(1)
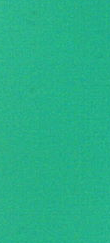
Papanicolaou-stained cervical smear.
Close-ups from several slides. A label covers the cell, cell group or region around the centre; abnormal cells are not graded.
Classified as not interpretable.
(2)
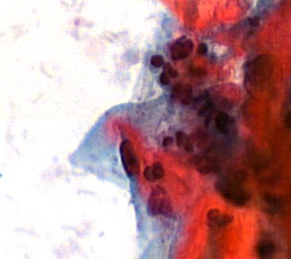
Classified as negative for intraepithelial lesion or malignancy (NILM).
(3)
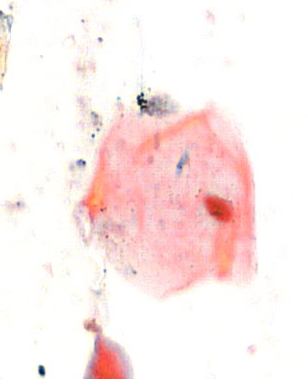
Not interpretable.
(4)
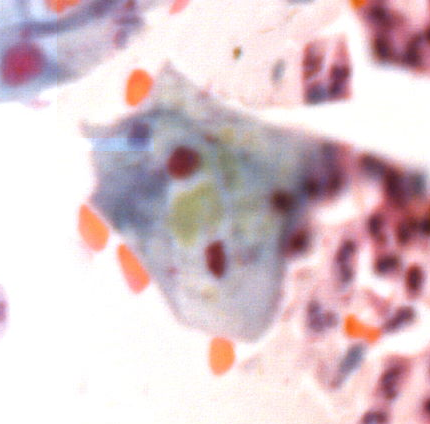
Seen here: not interpretable.
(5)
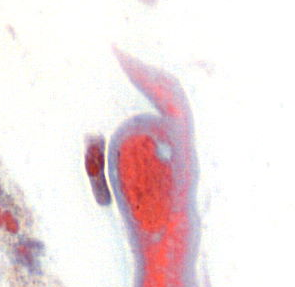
Classified as not interpretable.